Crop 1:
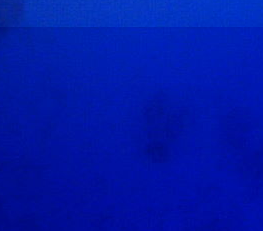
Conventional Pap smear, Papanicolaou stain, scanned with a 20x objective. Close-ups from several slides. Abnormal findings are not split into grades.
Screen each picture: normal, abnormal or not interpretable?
Read as unsuitable for assessment.
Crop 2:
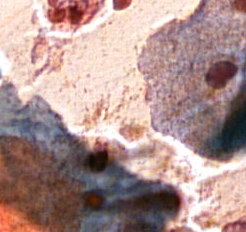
Interpretation: normal cells (NILM).
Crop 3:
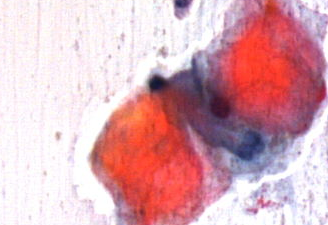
Classified as normal cells (NILM).
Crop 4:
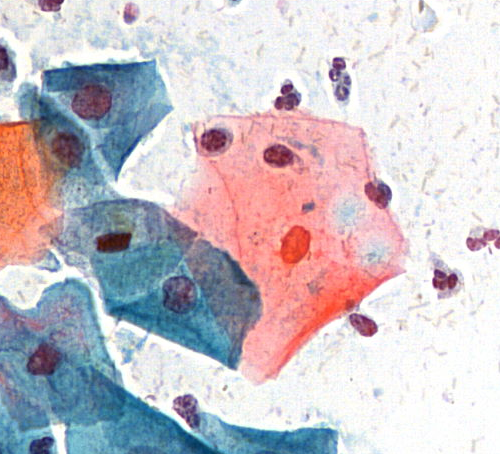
Normal cells (NILM).
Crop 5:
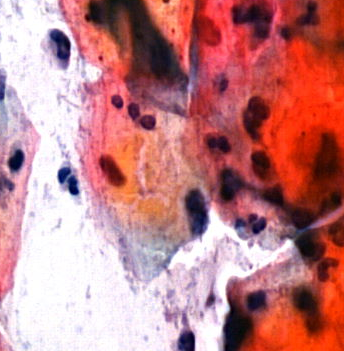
Classified as normal cells (NILM).